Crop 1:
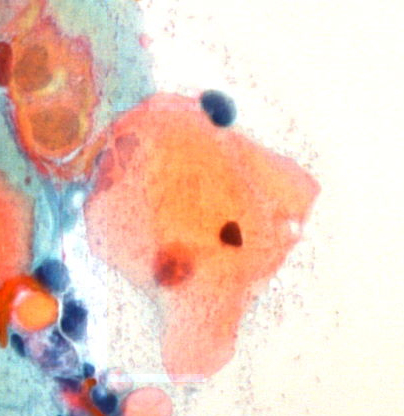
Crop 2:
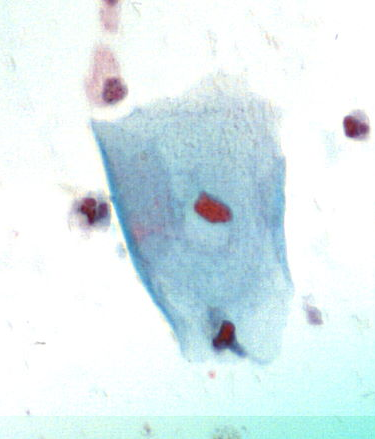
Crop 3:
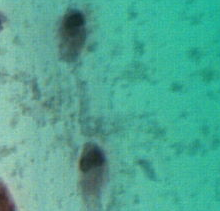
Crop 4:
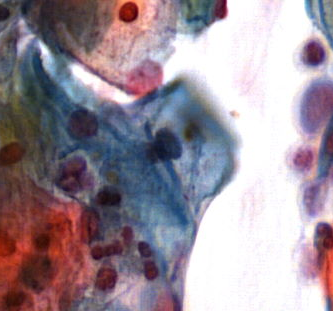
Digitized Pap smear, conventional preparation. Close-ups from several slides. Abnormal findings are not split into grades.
Crop 1: abnormal cells (epithelial cell abnormality)
Crop 2: negative for intraepithelial lesion or malignancy (NILM)
Crop 3: not suitable for evaluation
Crop 4: negative for intraepithelial lesion or malignancy (NILM)